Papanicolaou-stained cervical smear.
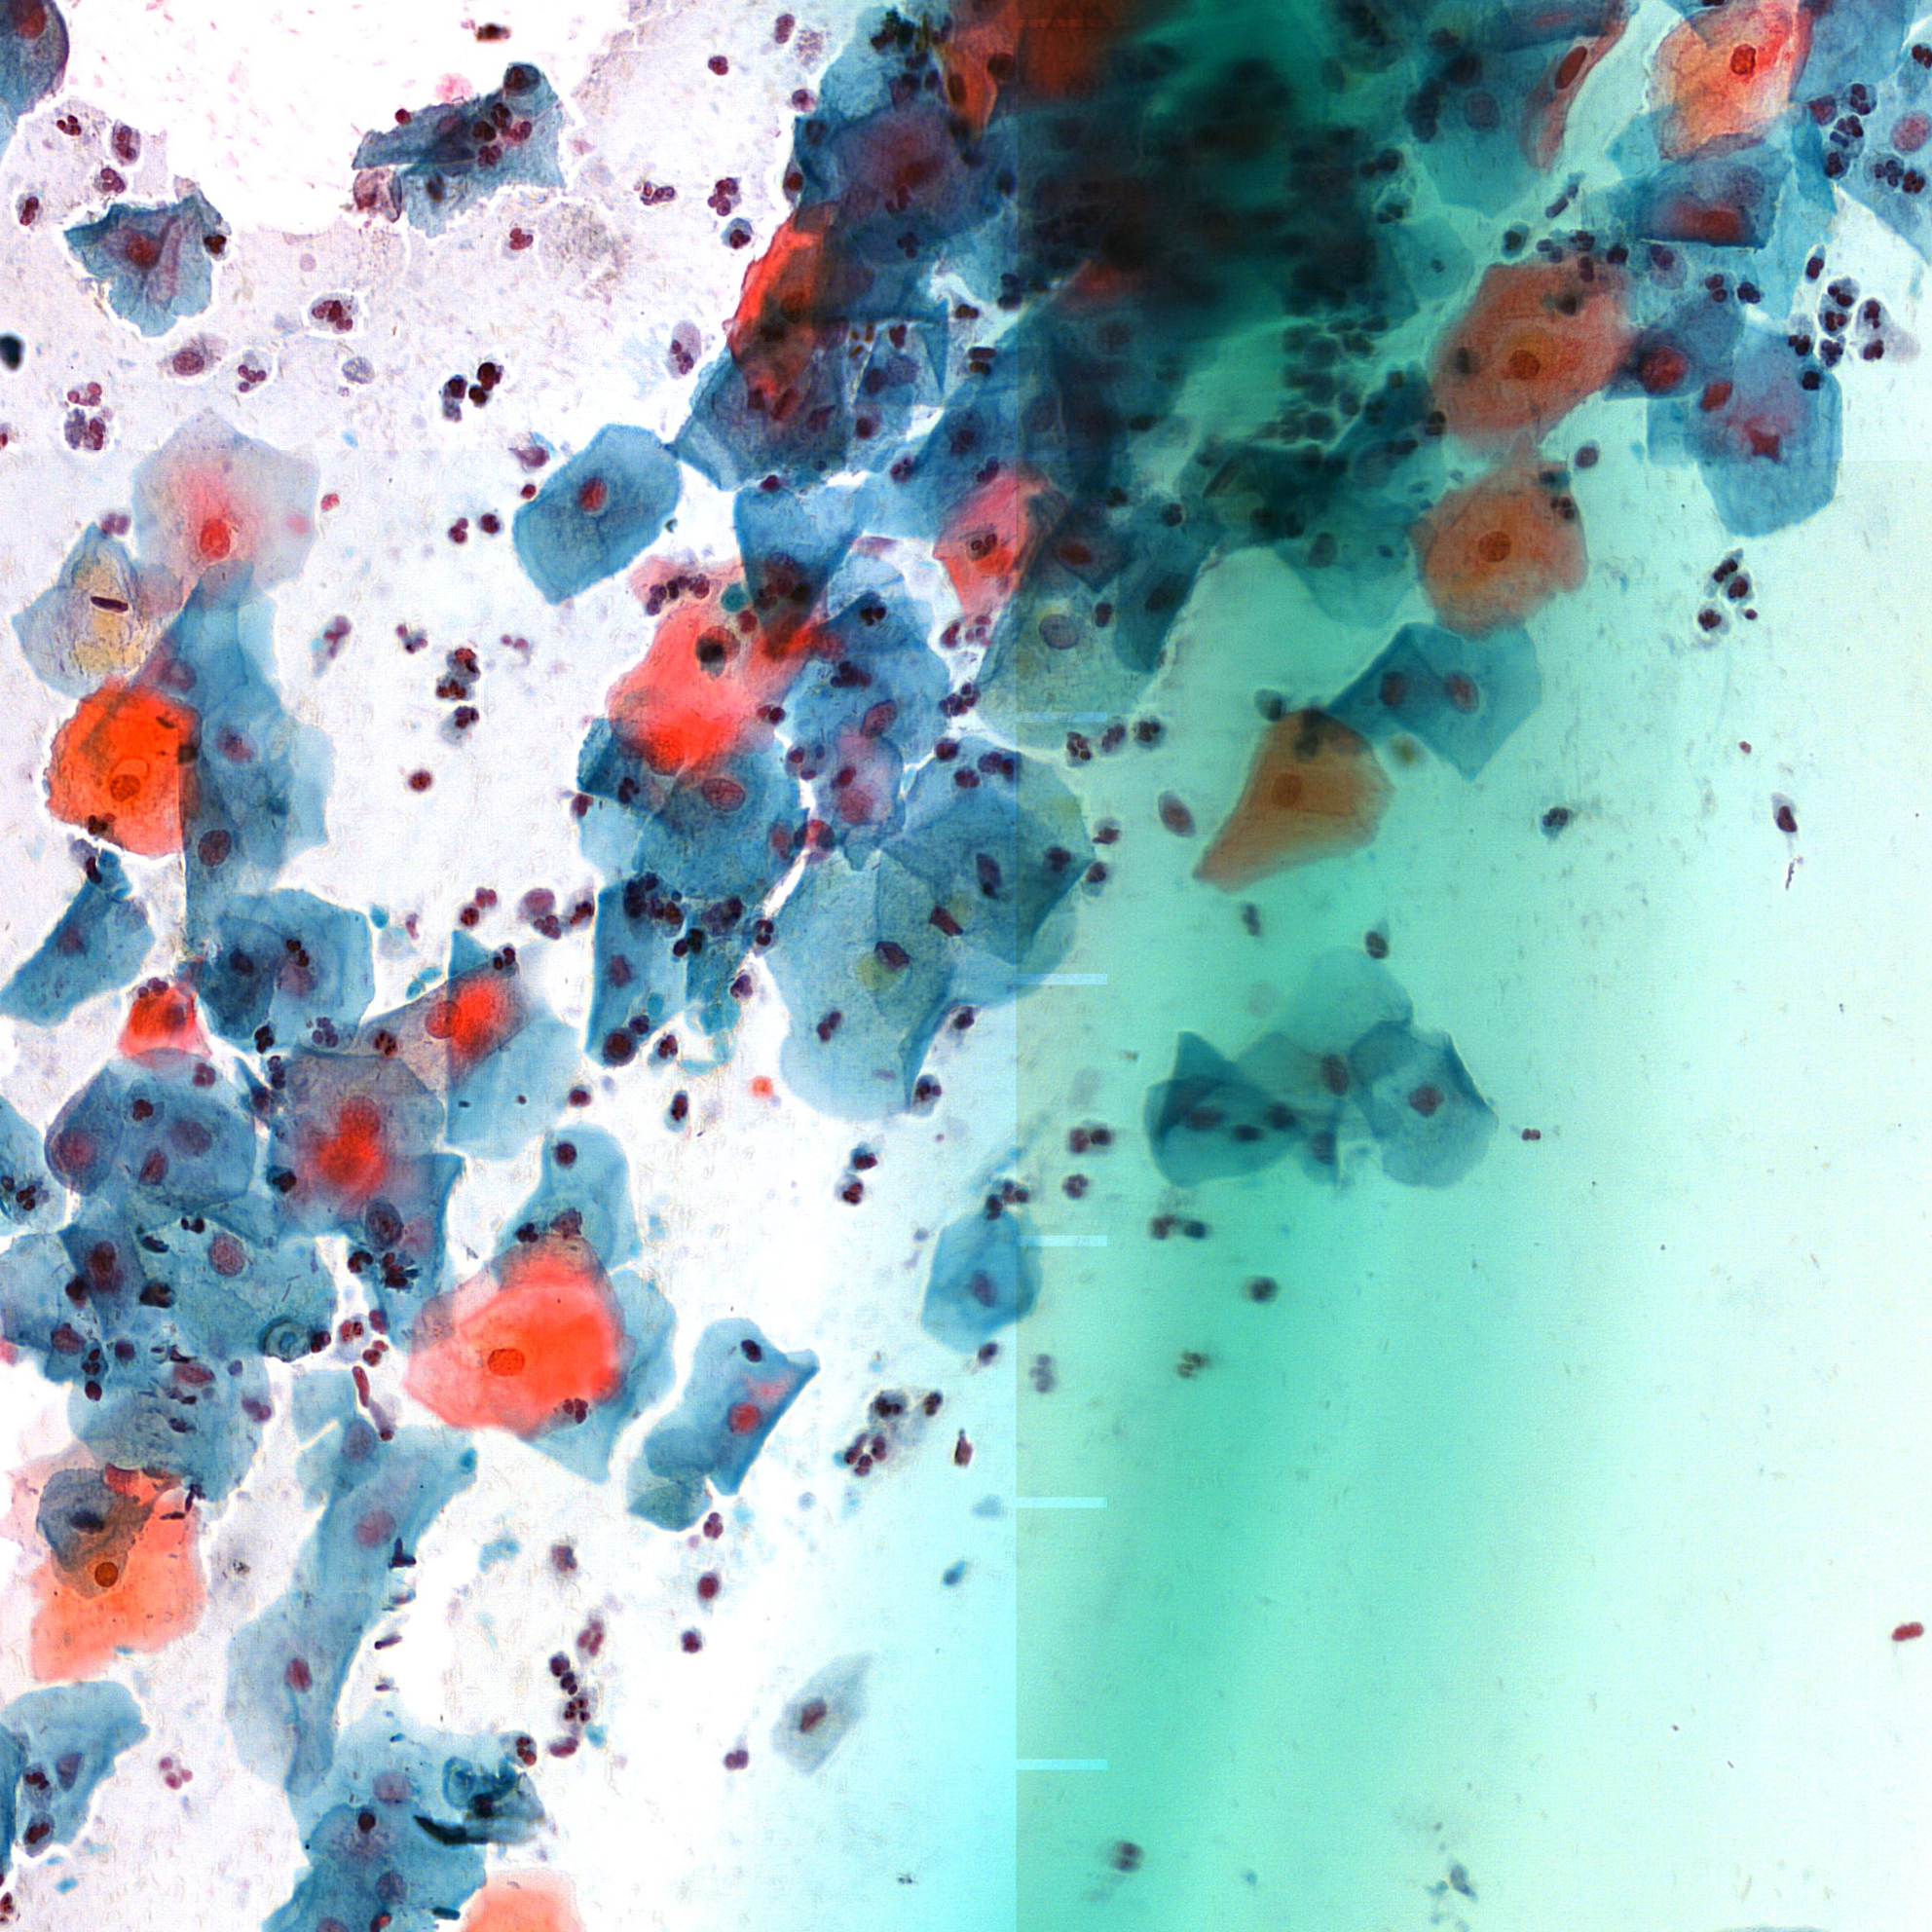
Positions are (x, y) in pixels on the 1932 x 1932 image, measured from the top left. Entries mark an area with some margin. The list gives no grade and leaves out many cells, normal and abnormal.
Normal cells (NILM): (161, 264); (594, 513); (864, 664); (71, 956); (495, 1046); (707, 1430); (66, 1759)